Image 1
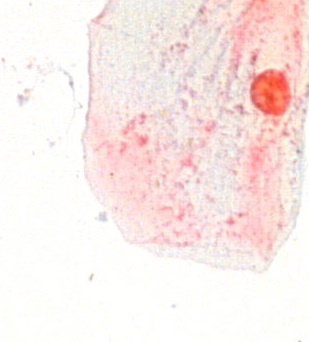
Papanicolaou-stained cervical smear.
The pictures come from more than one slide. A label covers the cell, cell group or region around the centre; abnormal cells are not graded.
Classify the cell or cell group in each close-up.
Classified as normal, NILM.
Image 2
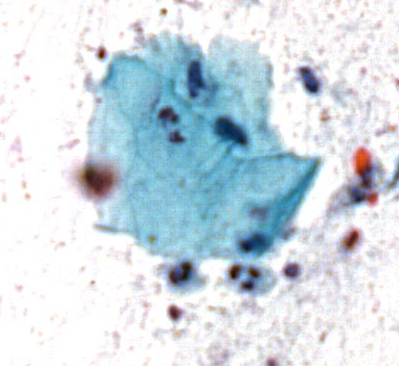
Classified as unsuitable for assessment.